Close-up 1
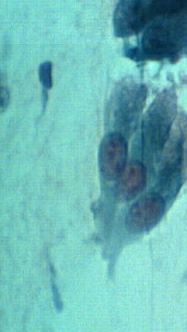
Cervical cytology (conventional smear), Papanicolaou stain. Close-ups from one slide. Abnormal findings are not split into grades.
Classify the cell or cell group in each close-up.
Classified as no epithelial abnormality (NILM).
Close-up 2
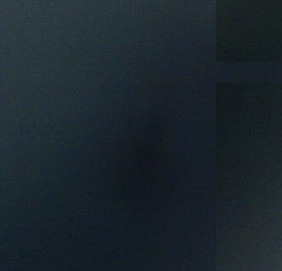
Interpretation: not interpretable.
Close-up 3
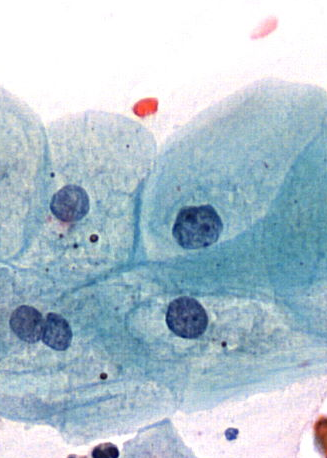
Seen here: epithelial cell abnormality.
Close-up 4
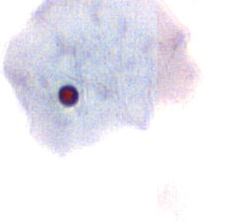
Interpretation: no epithelial abnormality (NILM).
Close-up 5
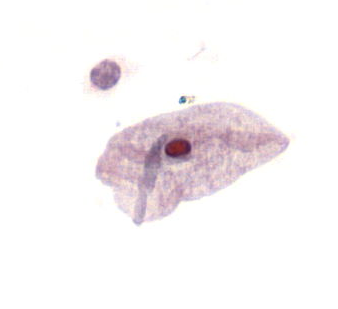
No epithelial abnormality (NILM).
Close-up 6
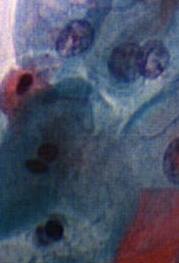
Seen here: no epithelial abnormality (NILM).